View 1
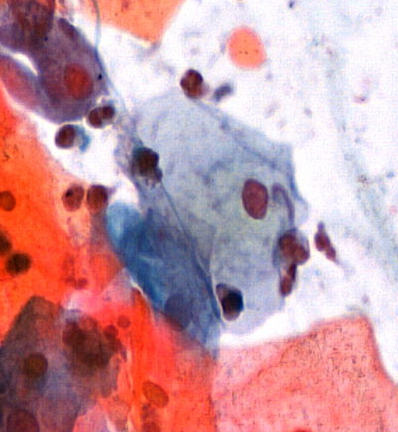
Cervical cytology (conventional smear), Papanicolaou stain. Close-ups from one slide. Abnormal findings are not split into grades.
Screening result: normal cells (NILM)
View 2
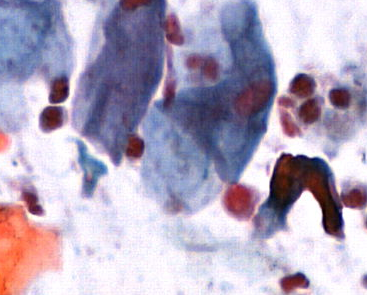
Screening result: normal cells (NILM)
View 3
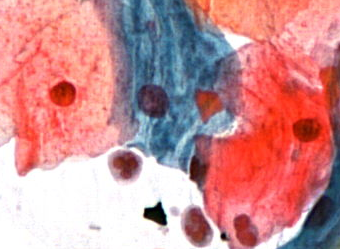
Screening result: normal cells (NILM)
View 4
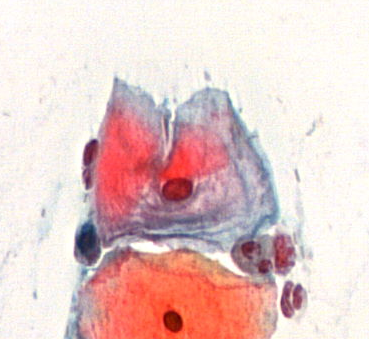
Screening result: normal cells (NILM)
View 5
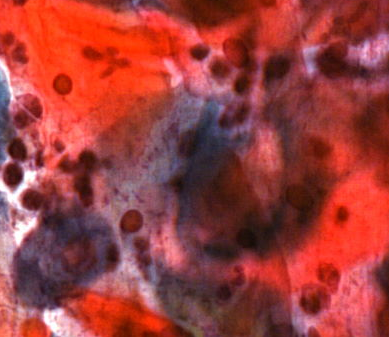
Screening result: not interpretable
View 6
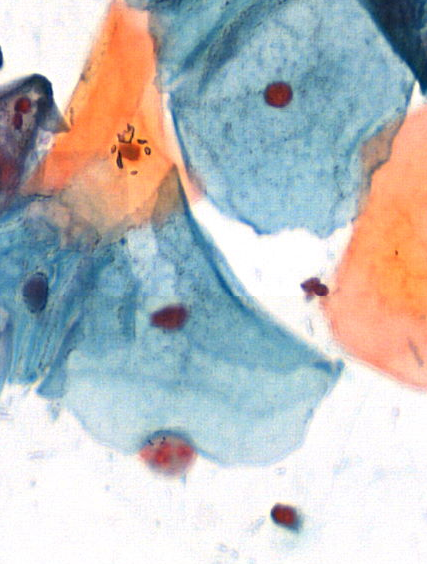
Screening result: normal cells (NILM)